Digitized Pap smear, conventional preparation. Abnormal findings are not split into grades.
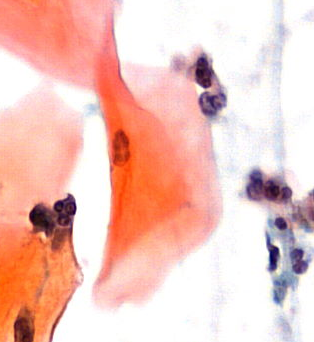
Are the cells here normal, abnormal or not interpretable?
Interpretation: negative for intraepithelial lesion or malignancy (NILM).